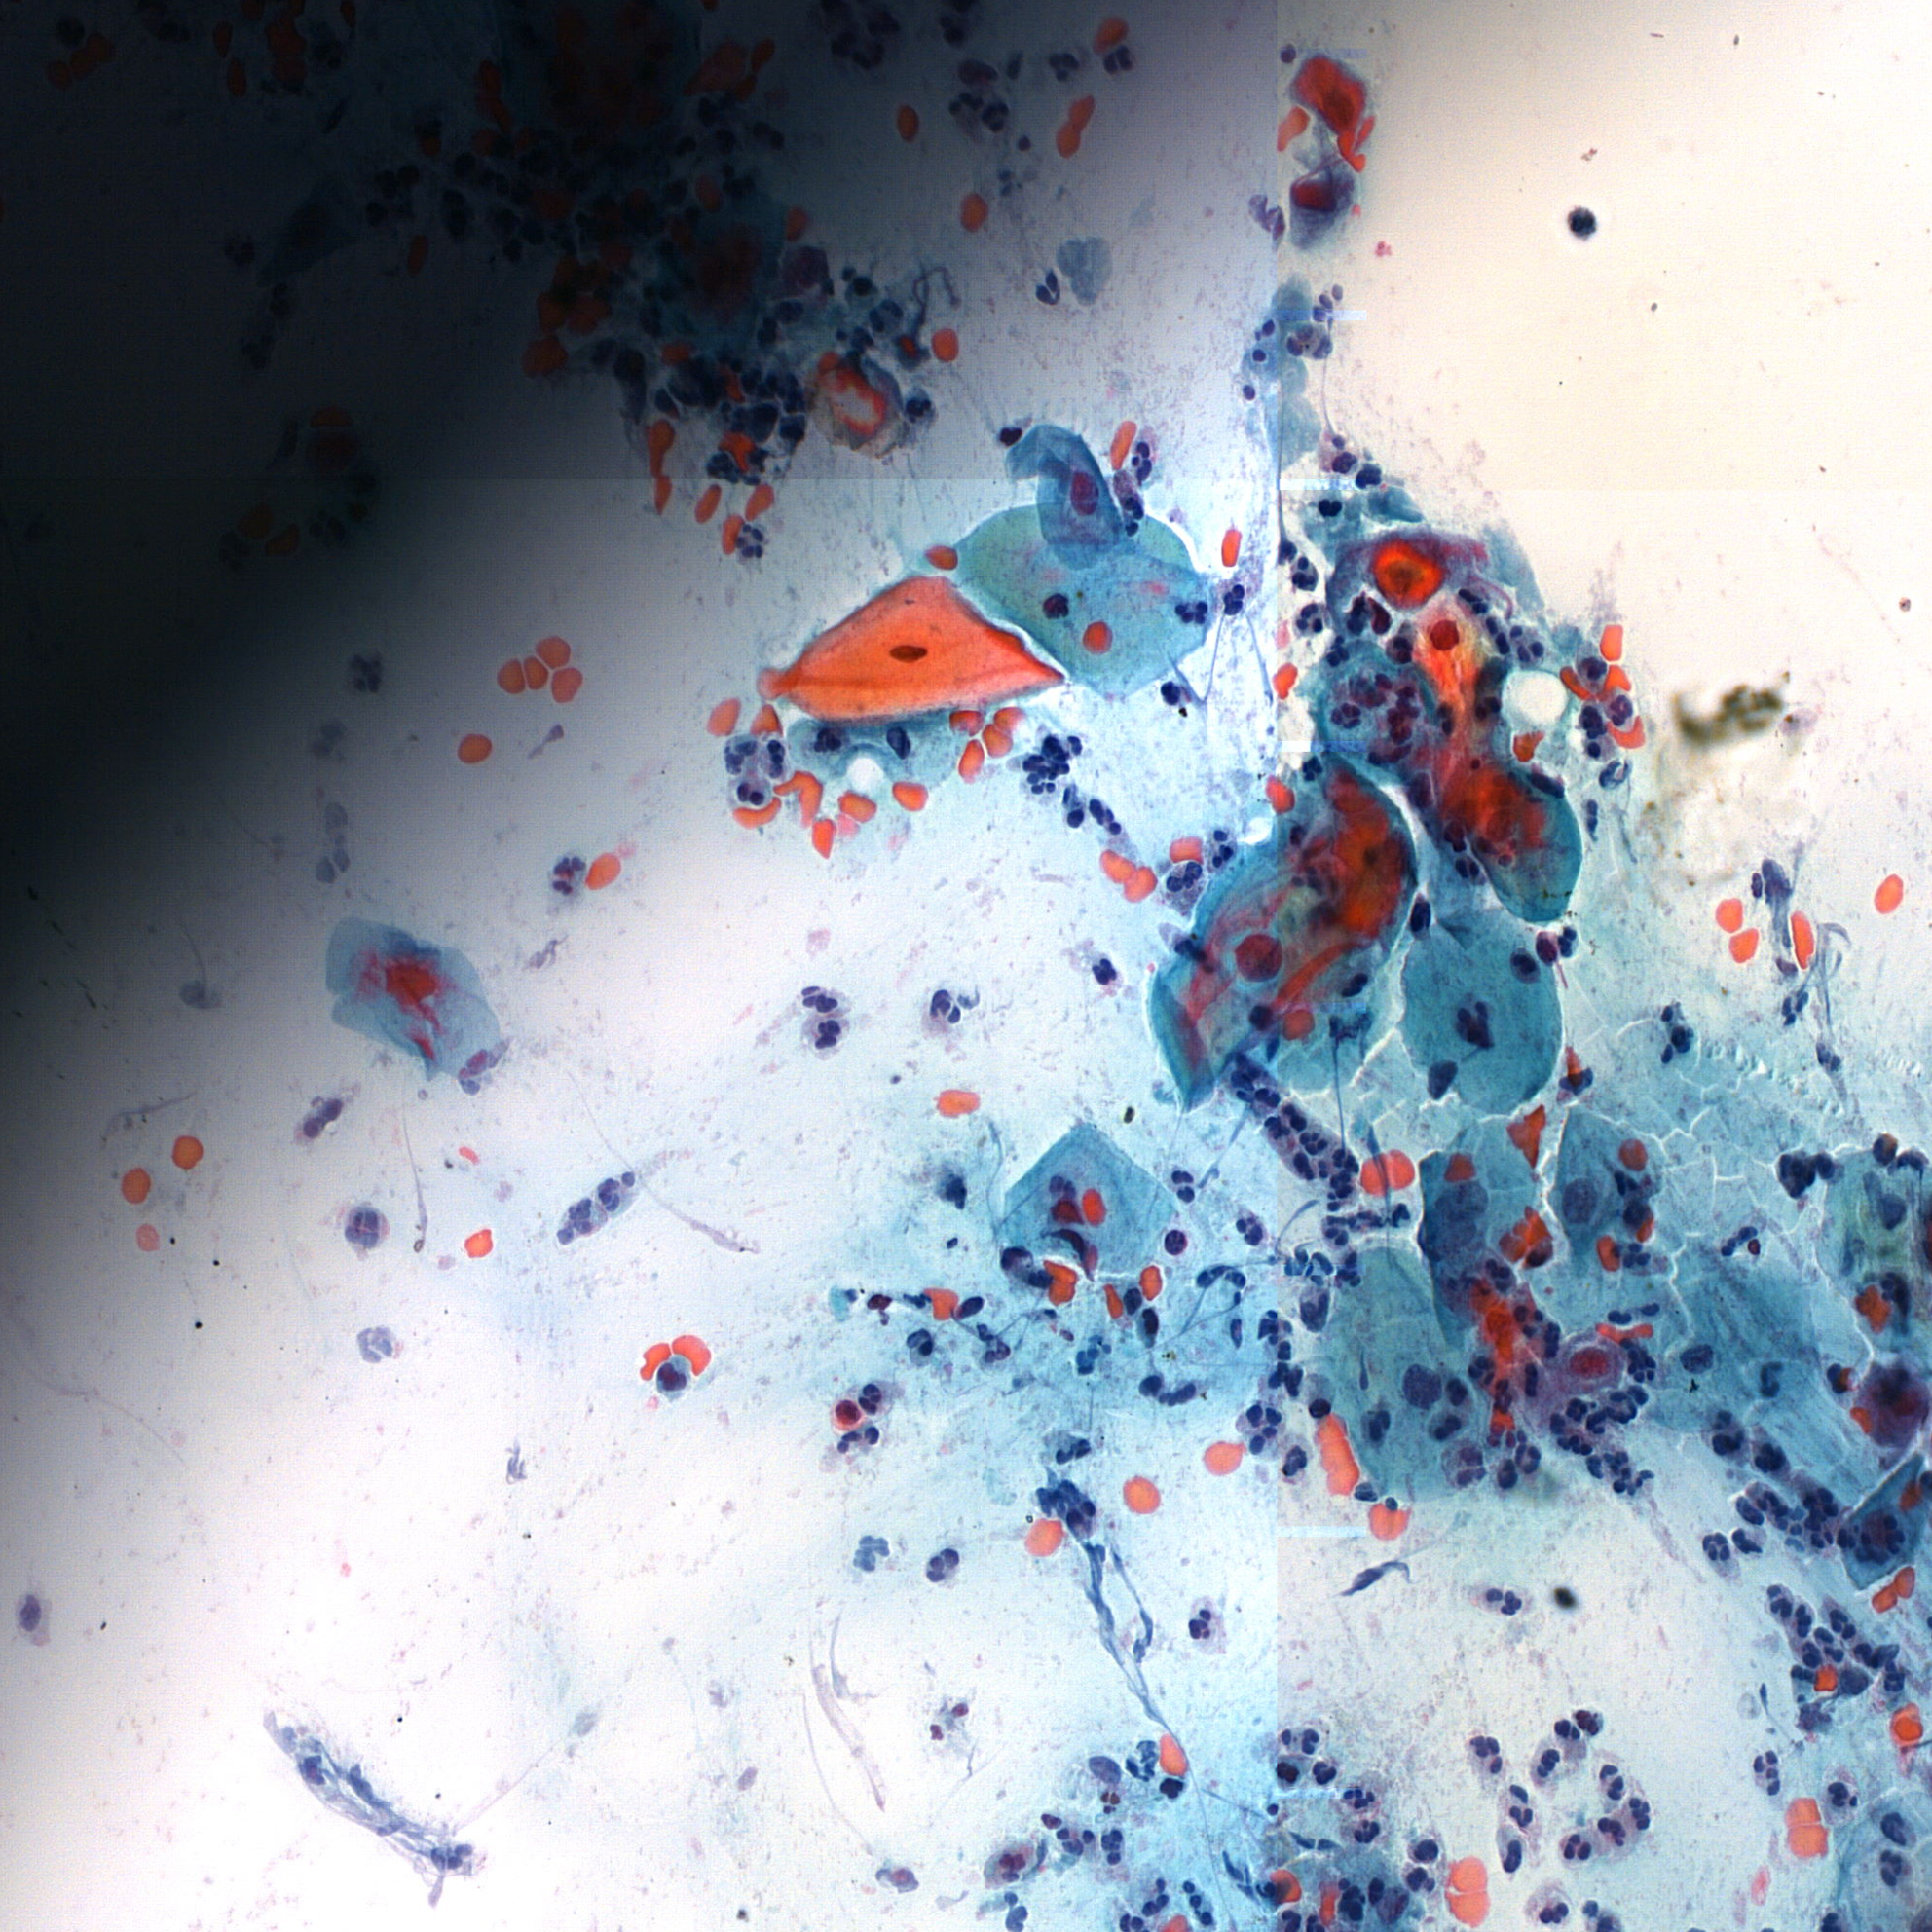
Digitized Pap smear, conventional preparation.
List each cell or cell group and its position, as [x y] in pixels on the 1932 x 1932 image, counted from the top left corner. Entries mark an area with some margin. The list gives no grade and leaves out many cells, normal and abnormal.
Normal, NILM at [818 676]
Normal, NILM at [1480 1026]
Abnormal epithelial cells at [1706 1292]